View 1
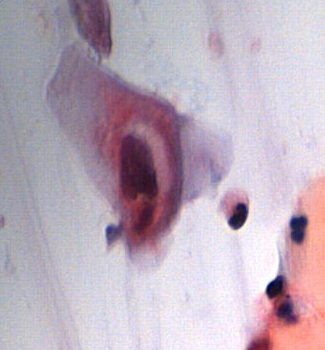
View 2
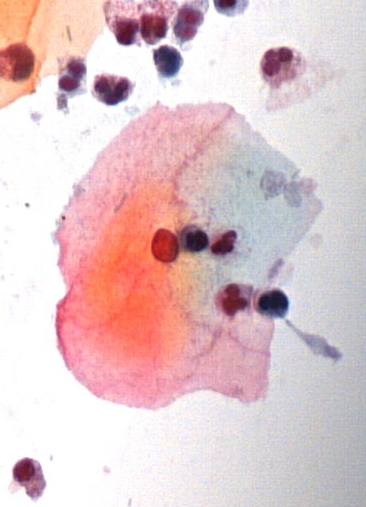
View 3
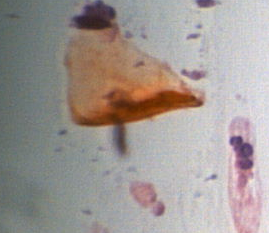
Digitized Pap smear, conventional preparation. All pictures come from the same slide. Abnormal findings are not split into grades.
View 1: abnormal cells (epithelial cell abnormality)
View 2: normal, NILM
View 3: normal, NILM